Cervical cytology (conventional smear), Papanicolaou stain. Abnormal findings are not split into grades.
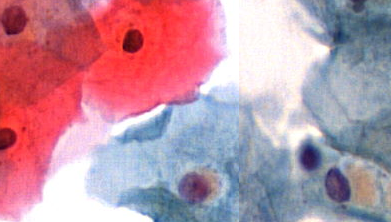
Screening result: negative for intraepithelial lesion or malignancy (NILM)